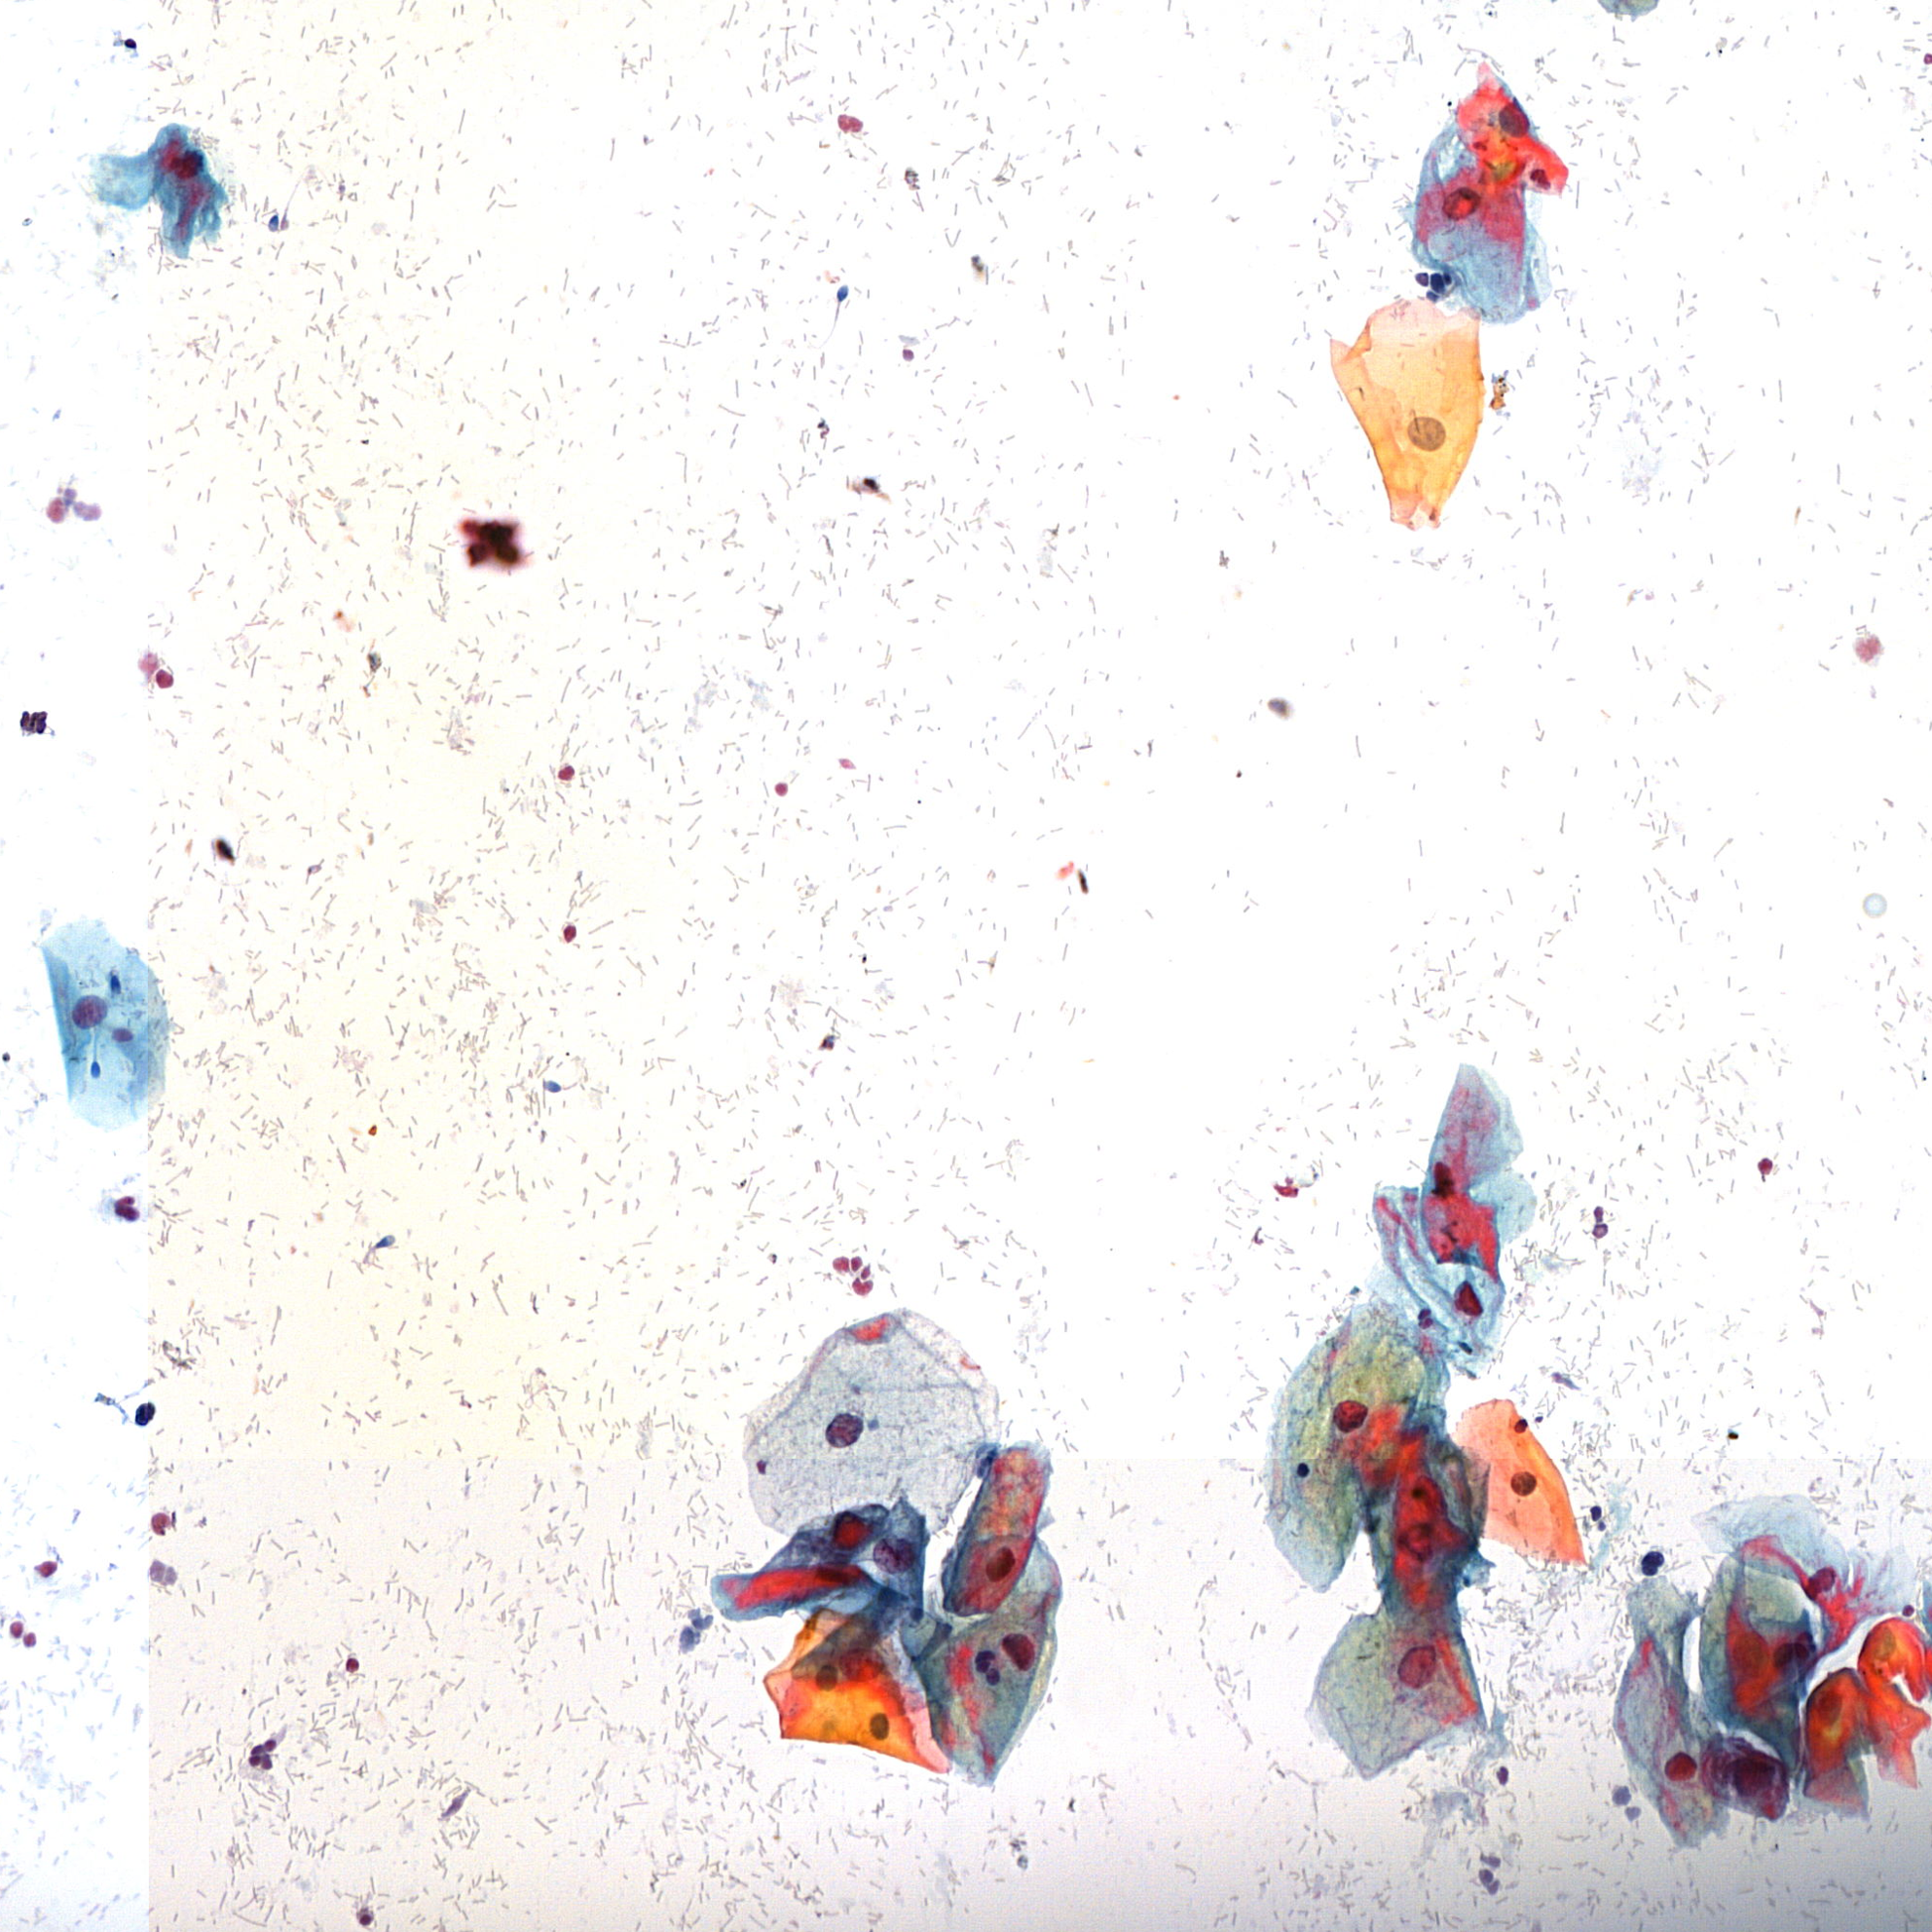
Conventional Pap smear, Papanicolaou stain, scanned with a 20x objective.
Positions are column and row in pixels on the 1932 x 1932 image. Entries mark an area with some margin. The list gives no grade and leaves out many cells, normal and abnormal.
- column 1477, row 236: negative for intraepithelial lesion or malignancy (NILM)
- column 98, row 1026: negative for intraepithelial lesion or malignancy (NILM)
- column 1477, row 1169: negative for intraepithelial lesion or malignancy (NILM)
- column 862, row 1397: negative for intraepithelial lesion or malignancy (NILM)